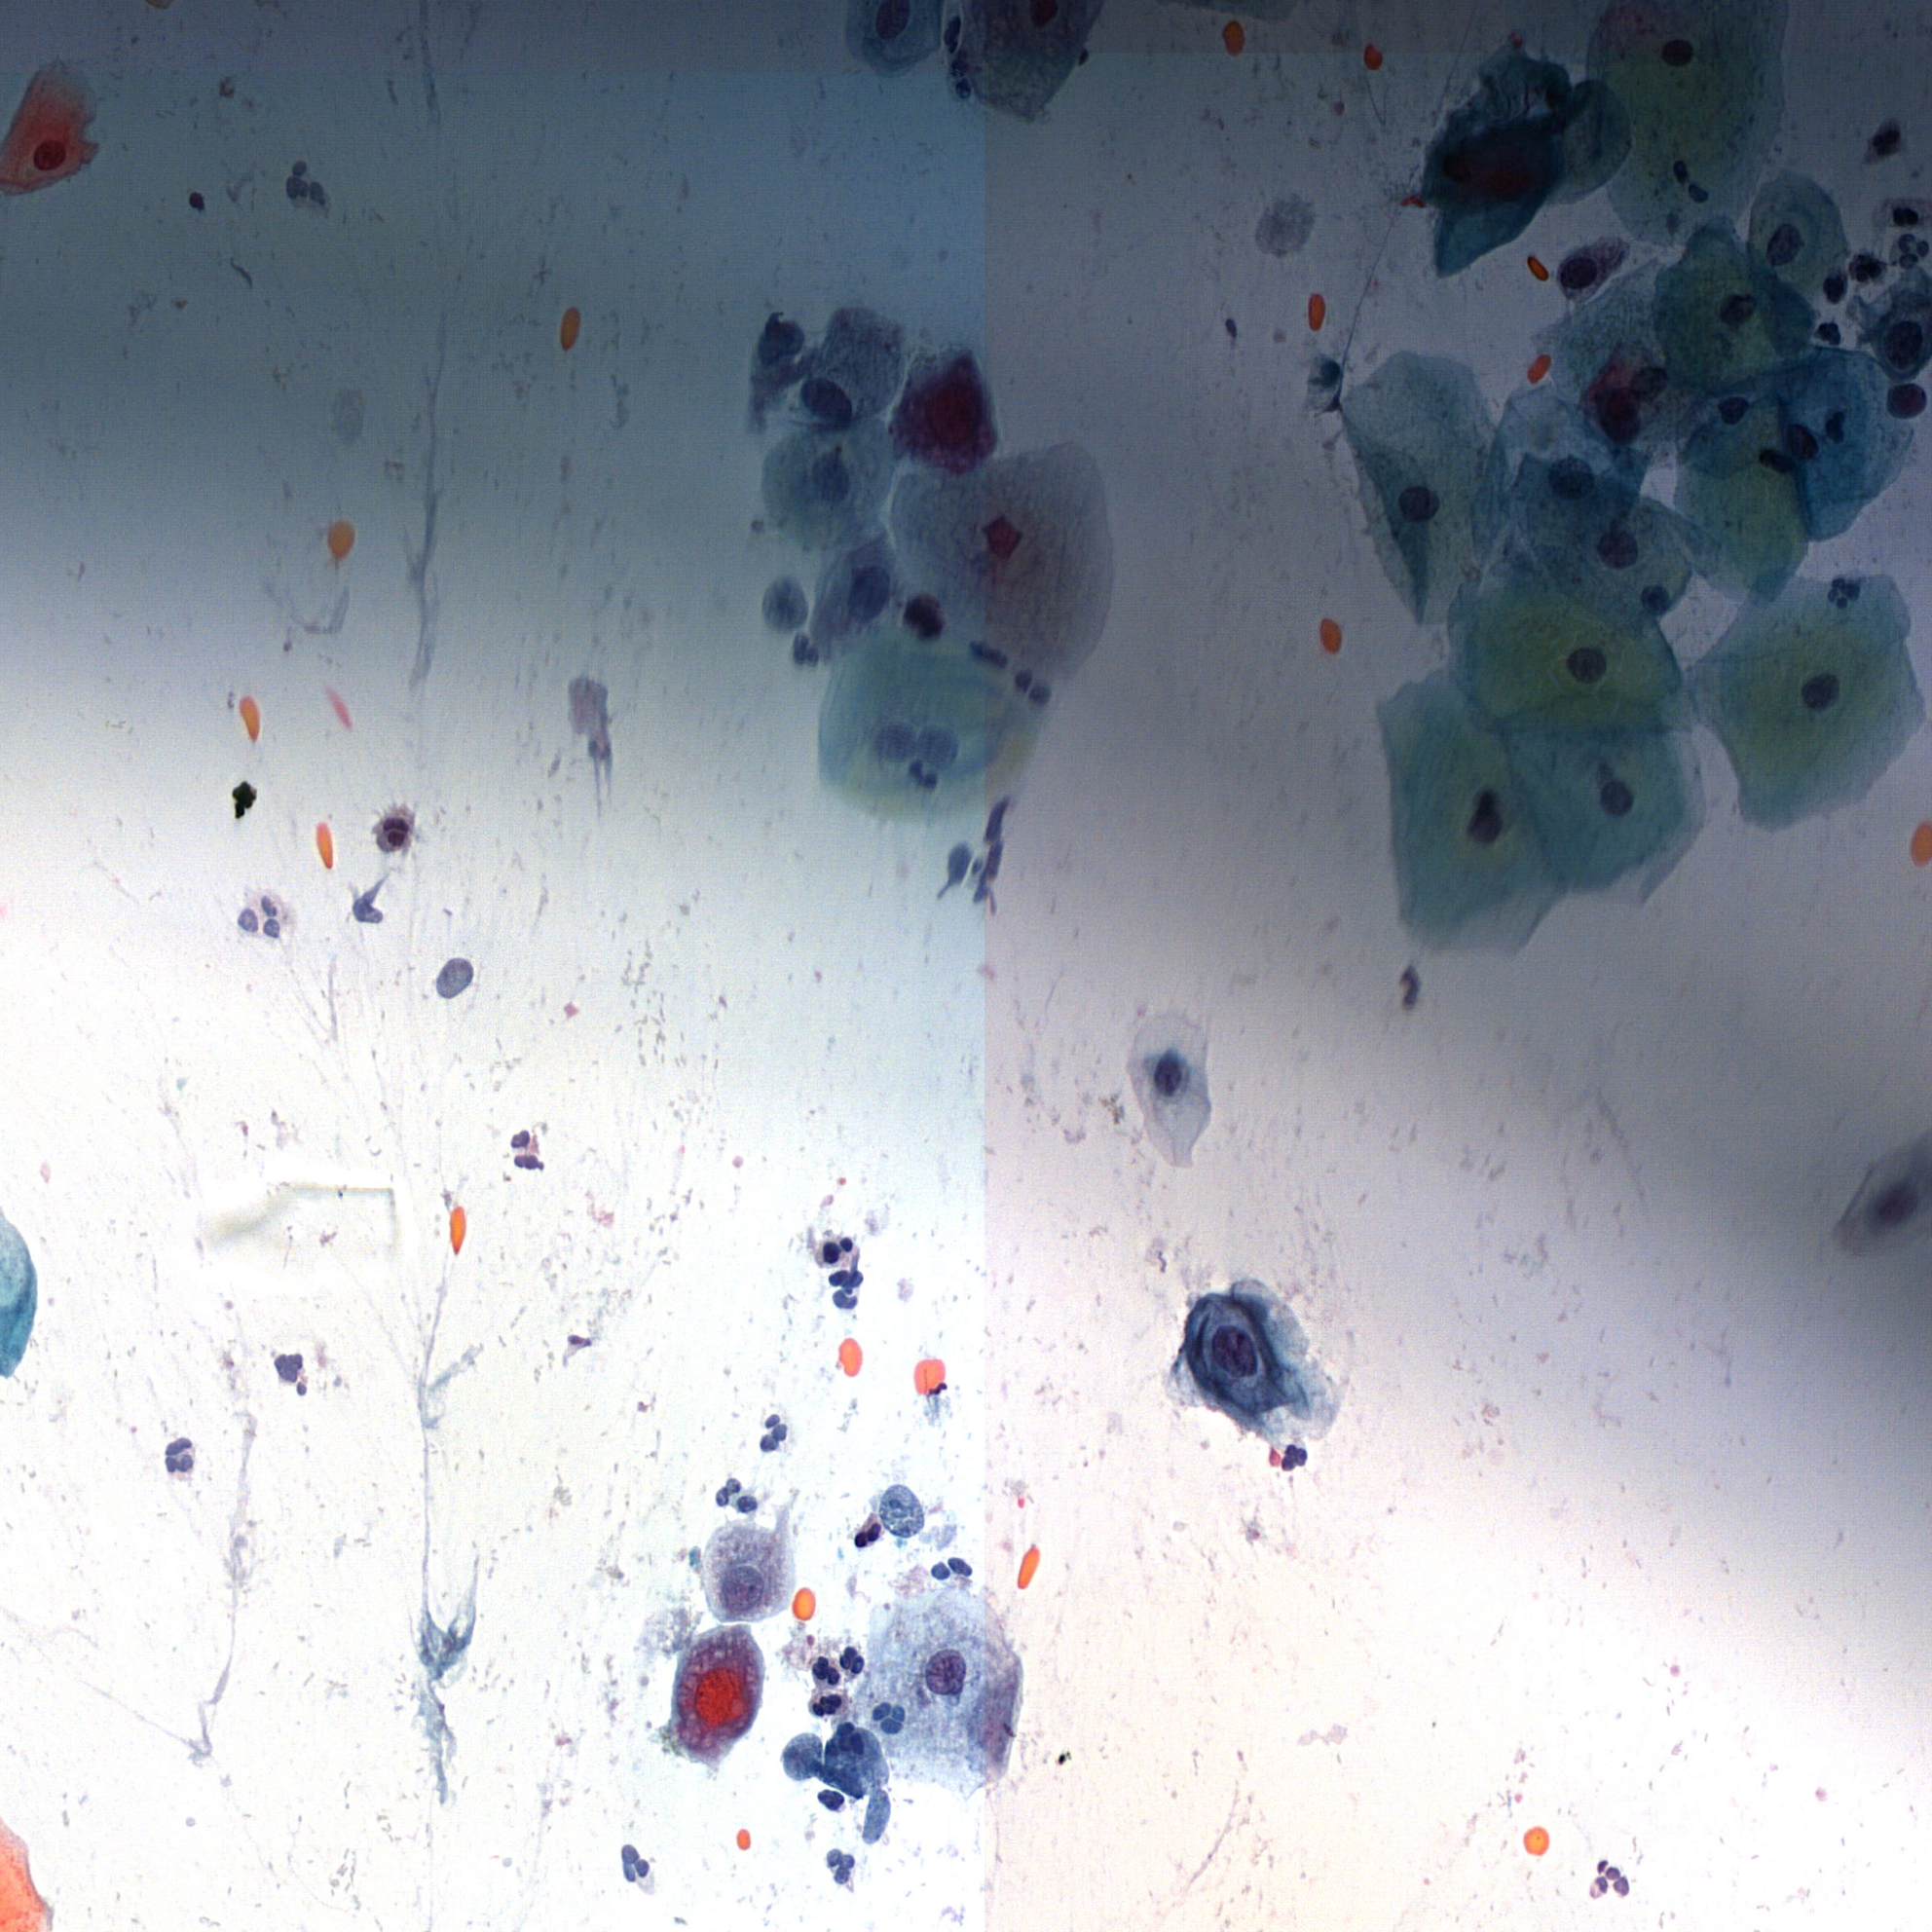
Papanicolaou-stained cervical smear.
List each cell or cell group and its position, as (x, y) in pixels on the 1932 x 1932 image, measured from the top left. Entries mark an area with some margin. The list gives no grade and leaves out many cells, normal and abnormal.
No epithelial abnormality (NILM) at (91, 190)
No epithelial abnormality (NILM) at (747, 372)
No epithelial abnormality (NILM) at (816, 495)
Epithelial cell abnormality at (1248, 1362)